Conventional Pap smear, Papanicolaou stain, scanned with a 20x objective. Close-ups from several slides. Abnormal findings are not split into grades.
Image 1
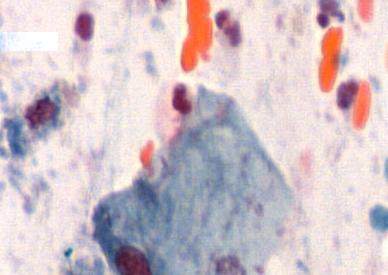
Read as unsuitable for assessment.
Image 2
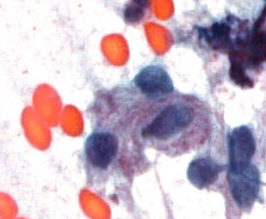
Interpretation: abnormal cells (epithelial cell abnormality).
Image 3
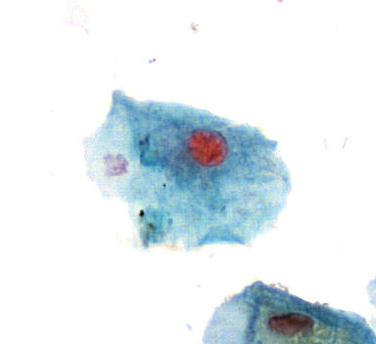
Negative for intraepithelial lesion or malignancy (NILM).
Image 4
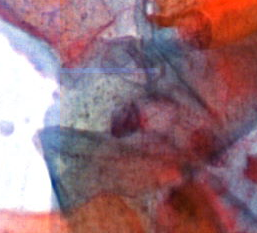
Negative for intraepithelial lesion or malignancy (NILM).